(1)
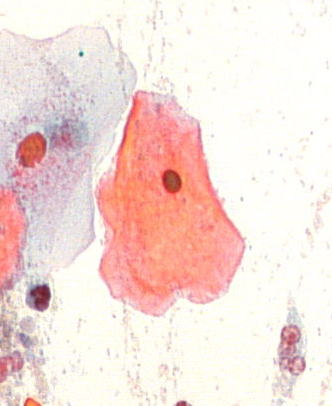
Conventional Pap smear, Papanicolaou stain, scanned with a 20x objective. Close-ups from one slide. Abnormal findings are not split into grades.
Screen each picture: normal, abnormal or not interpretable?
Classified as normal cells (NILM).
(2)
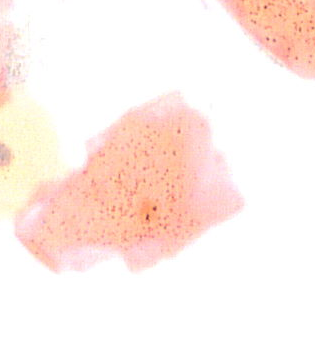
Not interpretable.
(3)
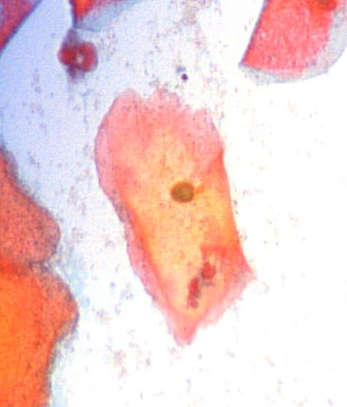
Interpretation: normal cells (NILM).
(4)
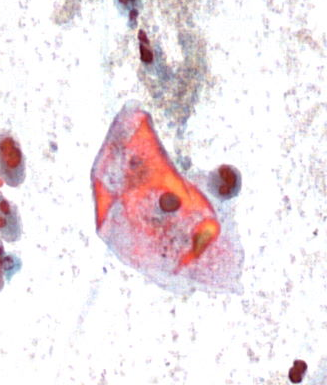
Read as normal cells (NILM).
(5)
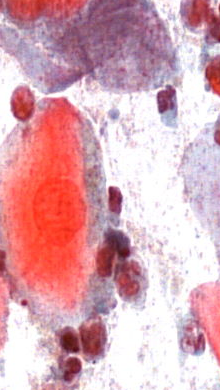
Seen here: abnormal cells (epithelial cell abnormality).
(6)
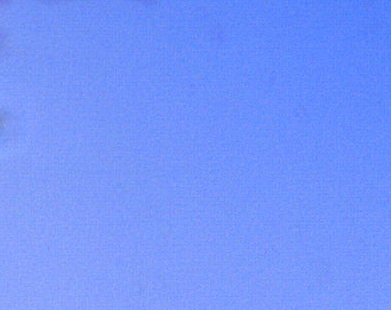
Classified as not interpretable.
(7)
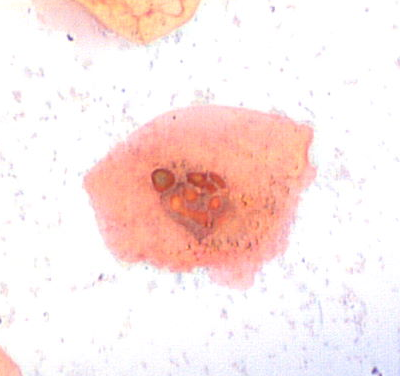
Read as not interpretable.
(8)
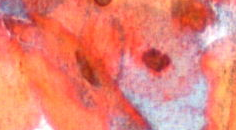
Read as not interpretable.